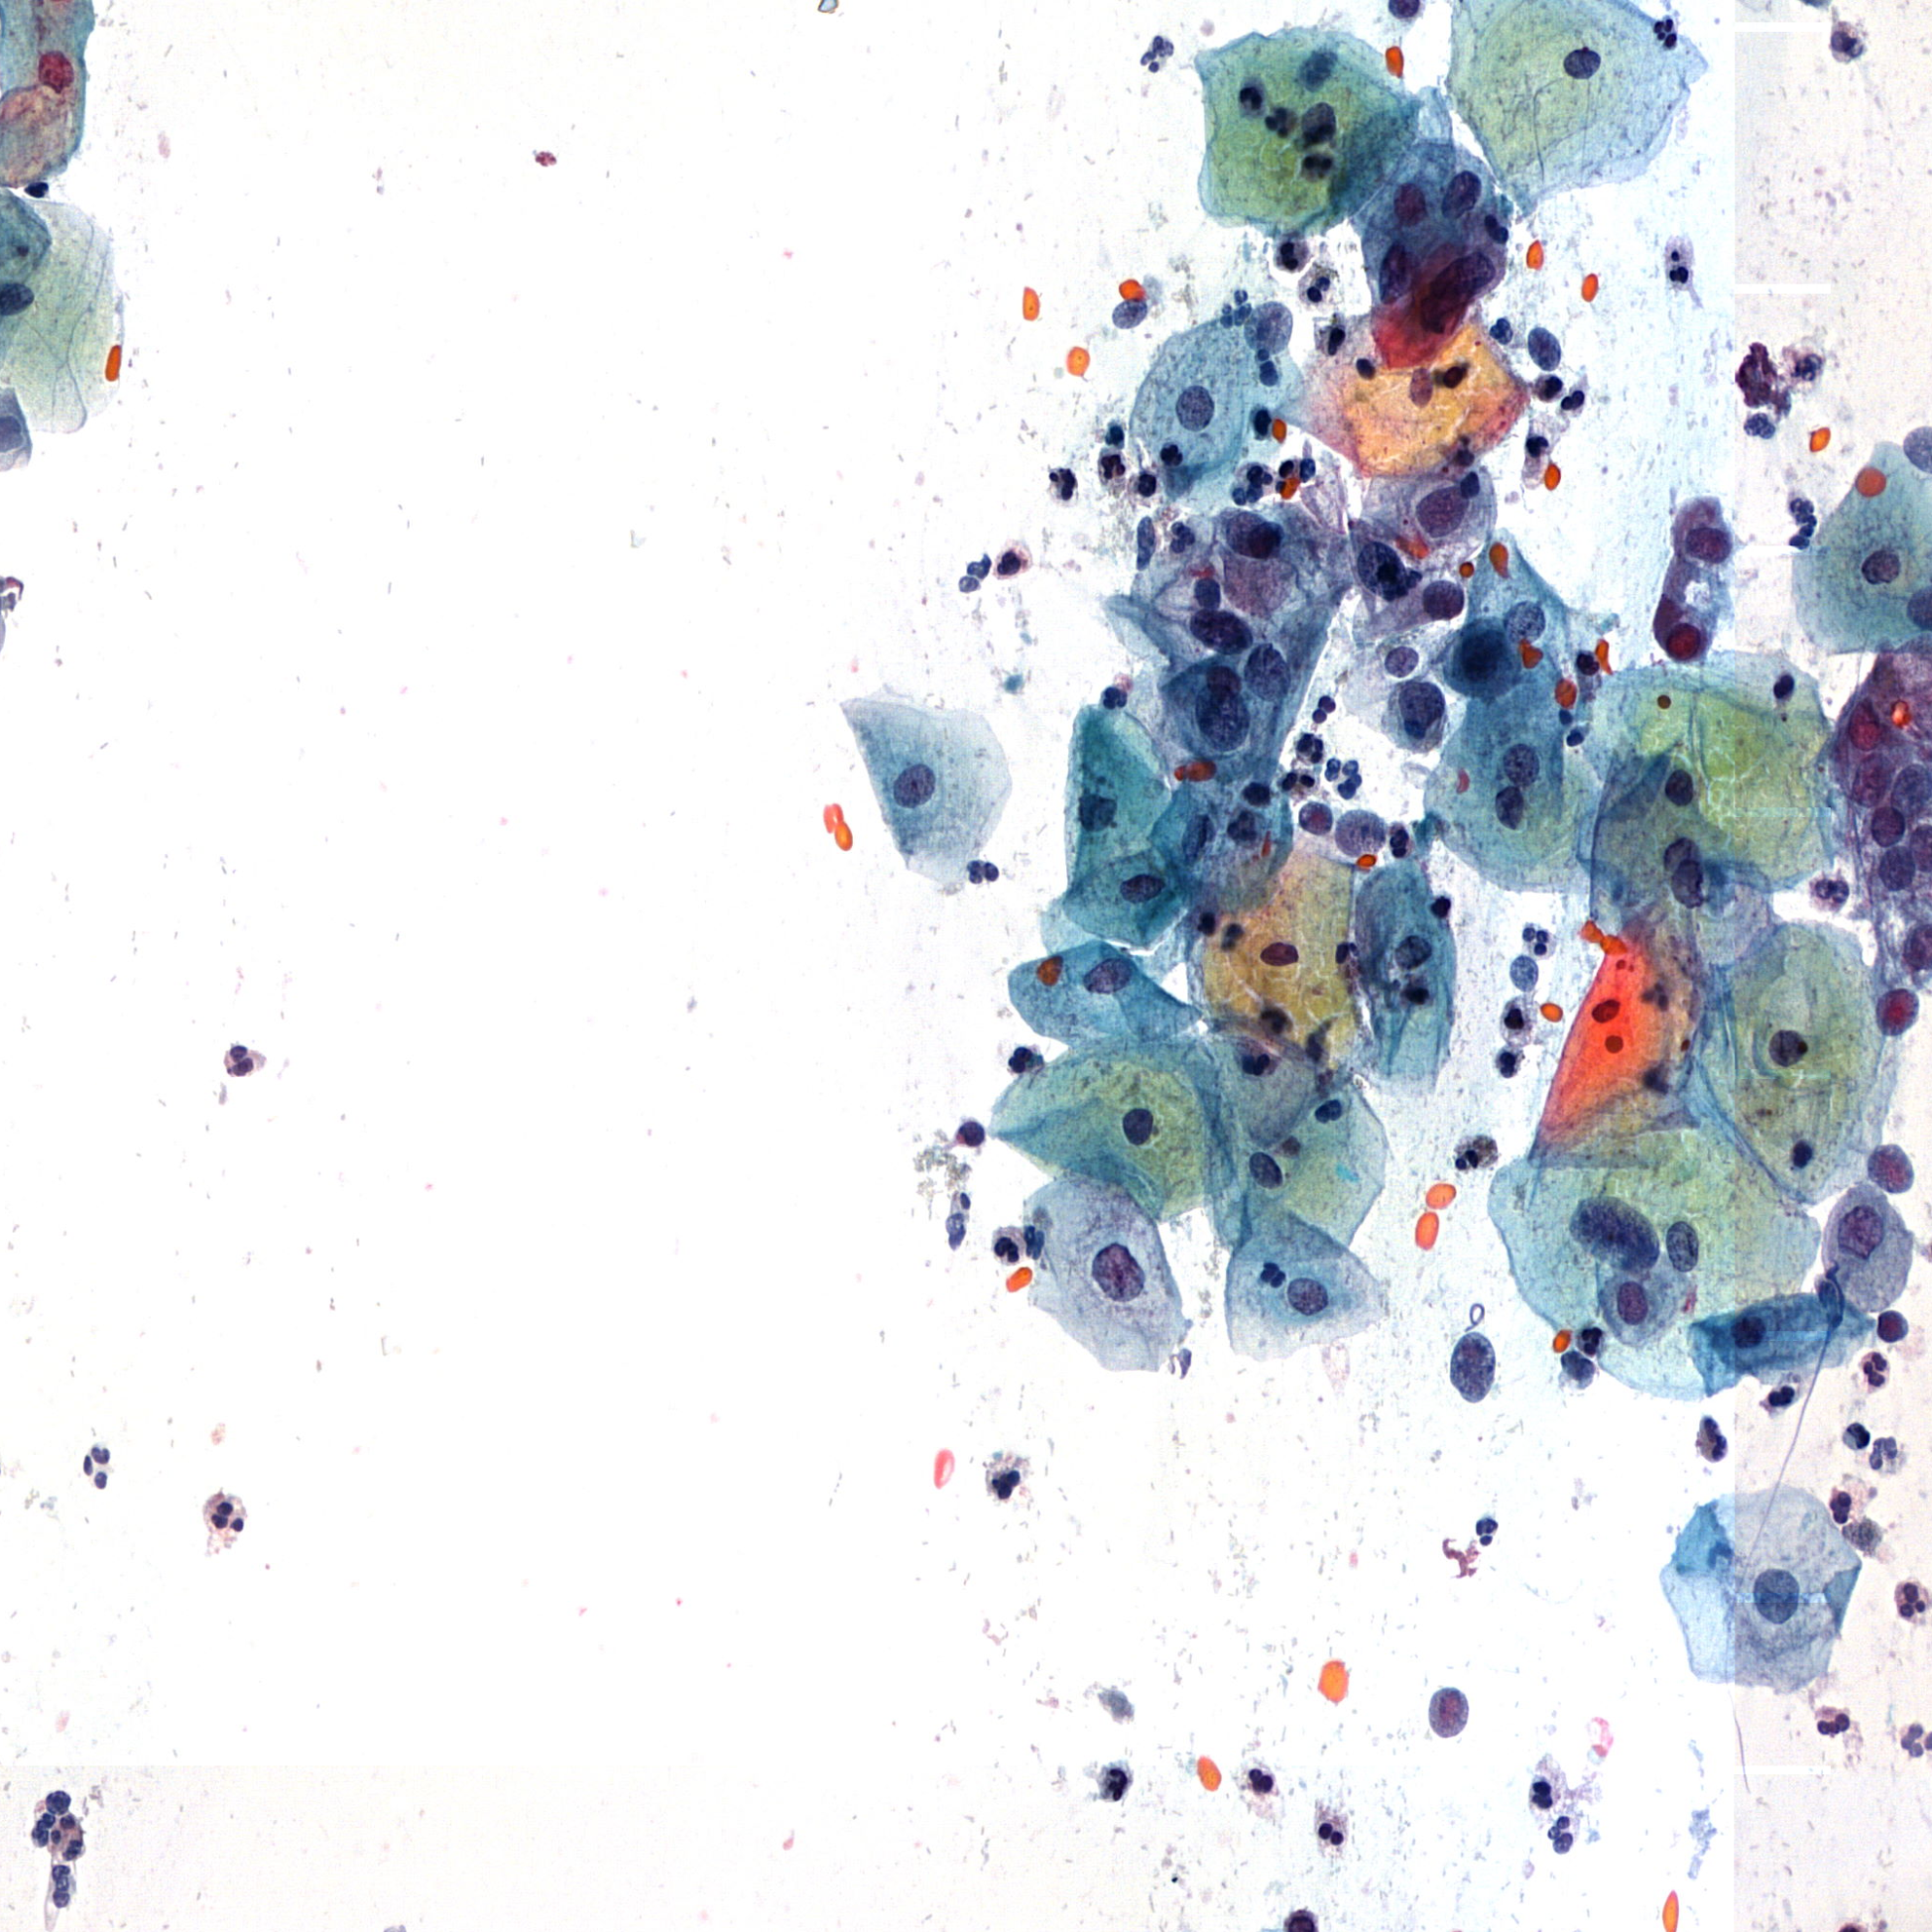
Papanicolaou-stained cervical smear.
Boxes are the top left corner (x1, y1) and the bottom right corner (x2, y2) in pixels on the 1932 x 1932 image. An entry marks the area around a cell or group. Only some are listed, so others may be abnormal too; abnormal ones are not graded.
- x1=0, y1=0, x2=176, y2=168: normal cells (NILM)
- x1=1638, y1=767, x2=1856, y2=982: abnormal epithelial cells
- x1=1478, y1=846, x2=1770, y2=1182: normal cells (NILM)
- x1=1576, y1=1397, x2=1932, y2=1785: normal cells (NILM)